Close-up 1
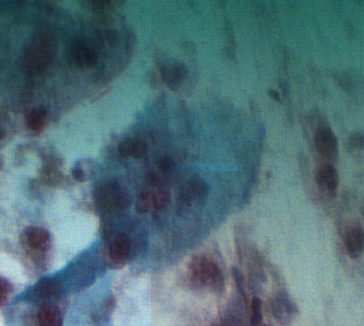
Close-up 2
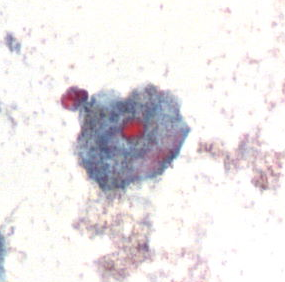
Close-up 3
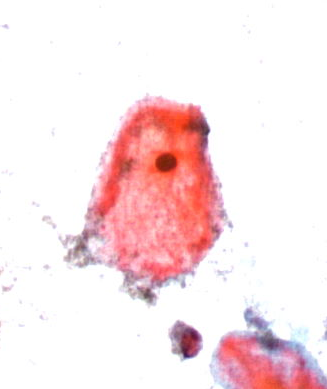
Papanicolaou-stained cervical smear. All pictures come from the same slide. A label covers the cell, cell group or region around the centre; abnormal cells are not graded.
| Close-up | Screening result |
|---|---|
| 1 | unsuitable for assessment |
| 2 | negative for intraepithelial lesion or malignancy (NILM) |
| 3 | negative for intraepithelial lesion or malignancy (NILM) |